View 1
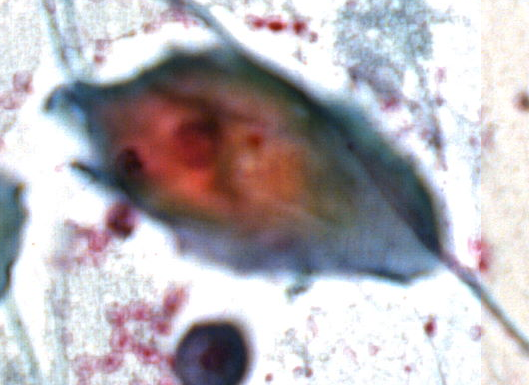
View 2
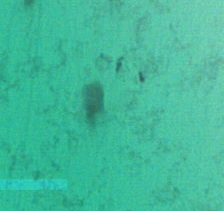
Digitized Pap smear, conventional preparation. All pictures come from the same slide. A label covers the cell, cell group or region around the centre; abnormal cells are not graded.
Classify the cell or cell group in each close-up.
View 1: not suitable for evaluation
View 2: not suitable for evaluation